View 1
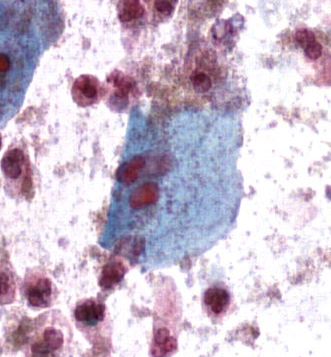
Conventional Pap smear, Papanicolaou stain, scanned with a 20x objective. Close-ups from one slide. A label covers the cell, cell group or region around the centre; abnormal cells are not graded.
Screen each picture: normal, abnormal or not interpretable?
Normal cells (NILM).
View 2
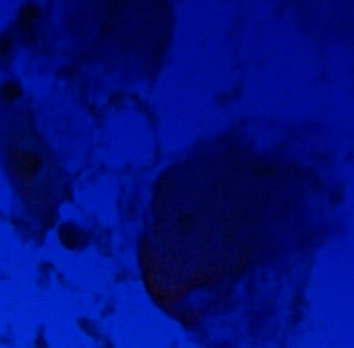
Seen here: unsuitable for assessment.
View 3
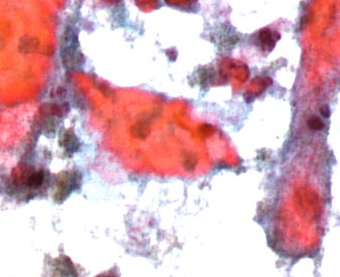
Interpretation: unsuitable for assessment.
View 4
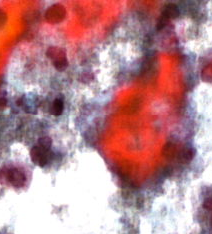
Classified as unsuitable for assessment.